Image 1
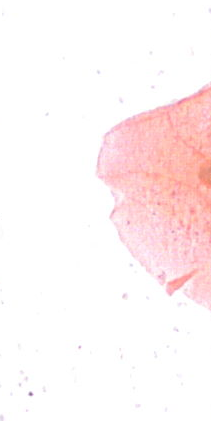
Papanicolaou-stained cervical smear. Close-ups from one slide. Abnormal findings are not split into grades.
Classified as not suitable for evaluation.
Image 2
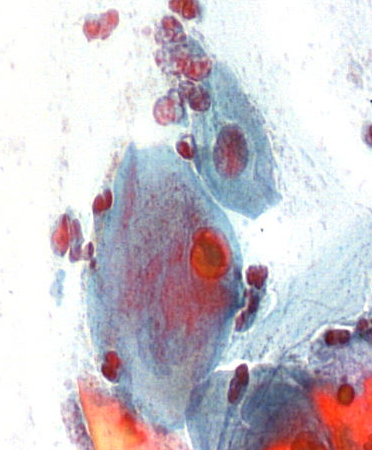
Read as abnormal cells (epithelial cell abnormality).
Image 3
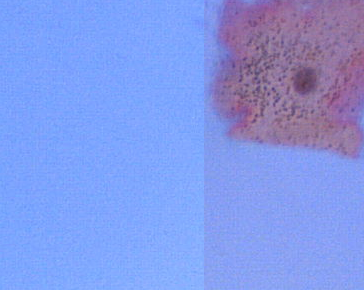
Read as not suitable for evaluation.
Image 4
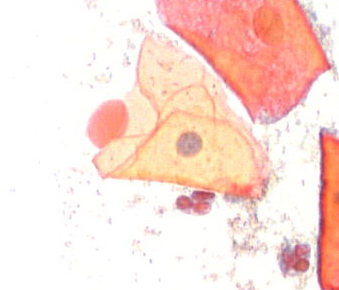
Read as no epithelial abnormality (NILM).
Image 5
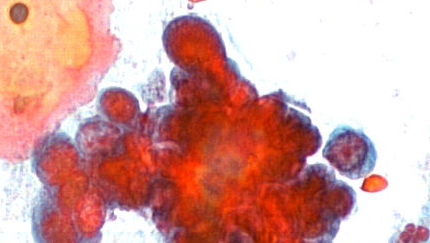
Classified as not suitable for evaluation.
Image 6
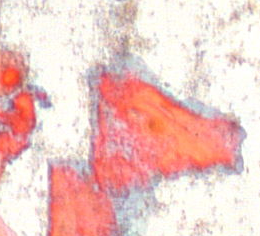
Classified as not suitable for evaluation.
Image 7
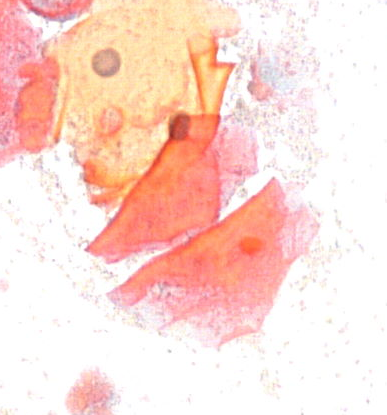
Interpretation: no epithelial abnormality (NILM).
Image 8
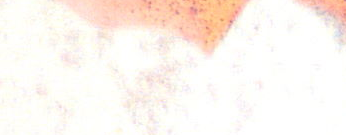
Read as not suitable for evaluation.